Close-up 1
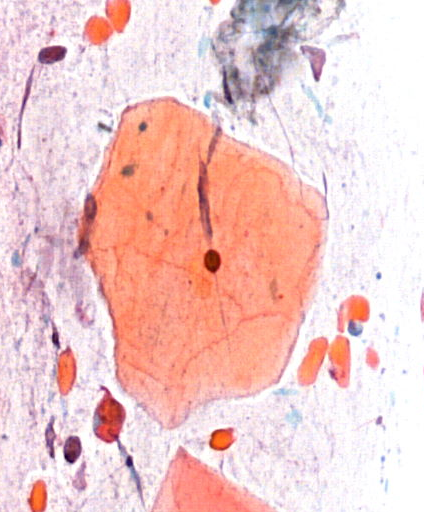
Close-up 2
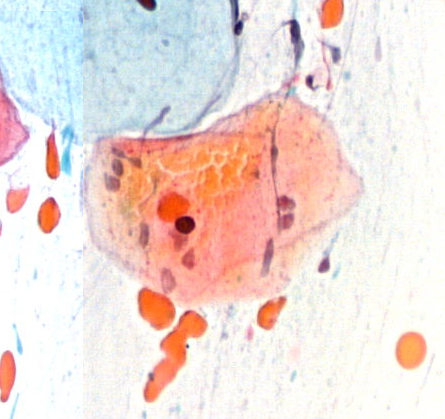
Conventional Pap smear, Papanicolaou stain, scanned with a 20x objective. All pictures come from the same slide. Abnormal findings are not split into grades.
Close-up 1: normal cells (NILM)
Close-up 2: normal cells (NILM)